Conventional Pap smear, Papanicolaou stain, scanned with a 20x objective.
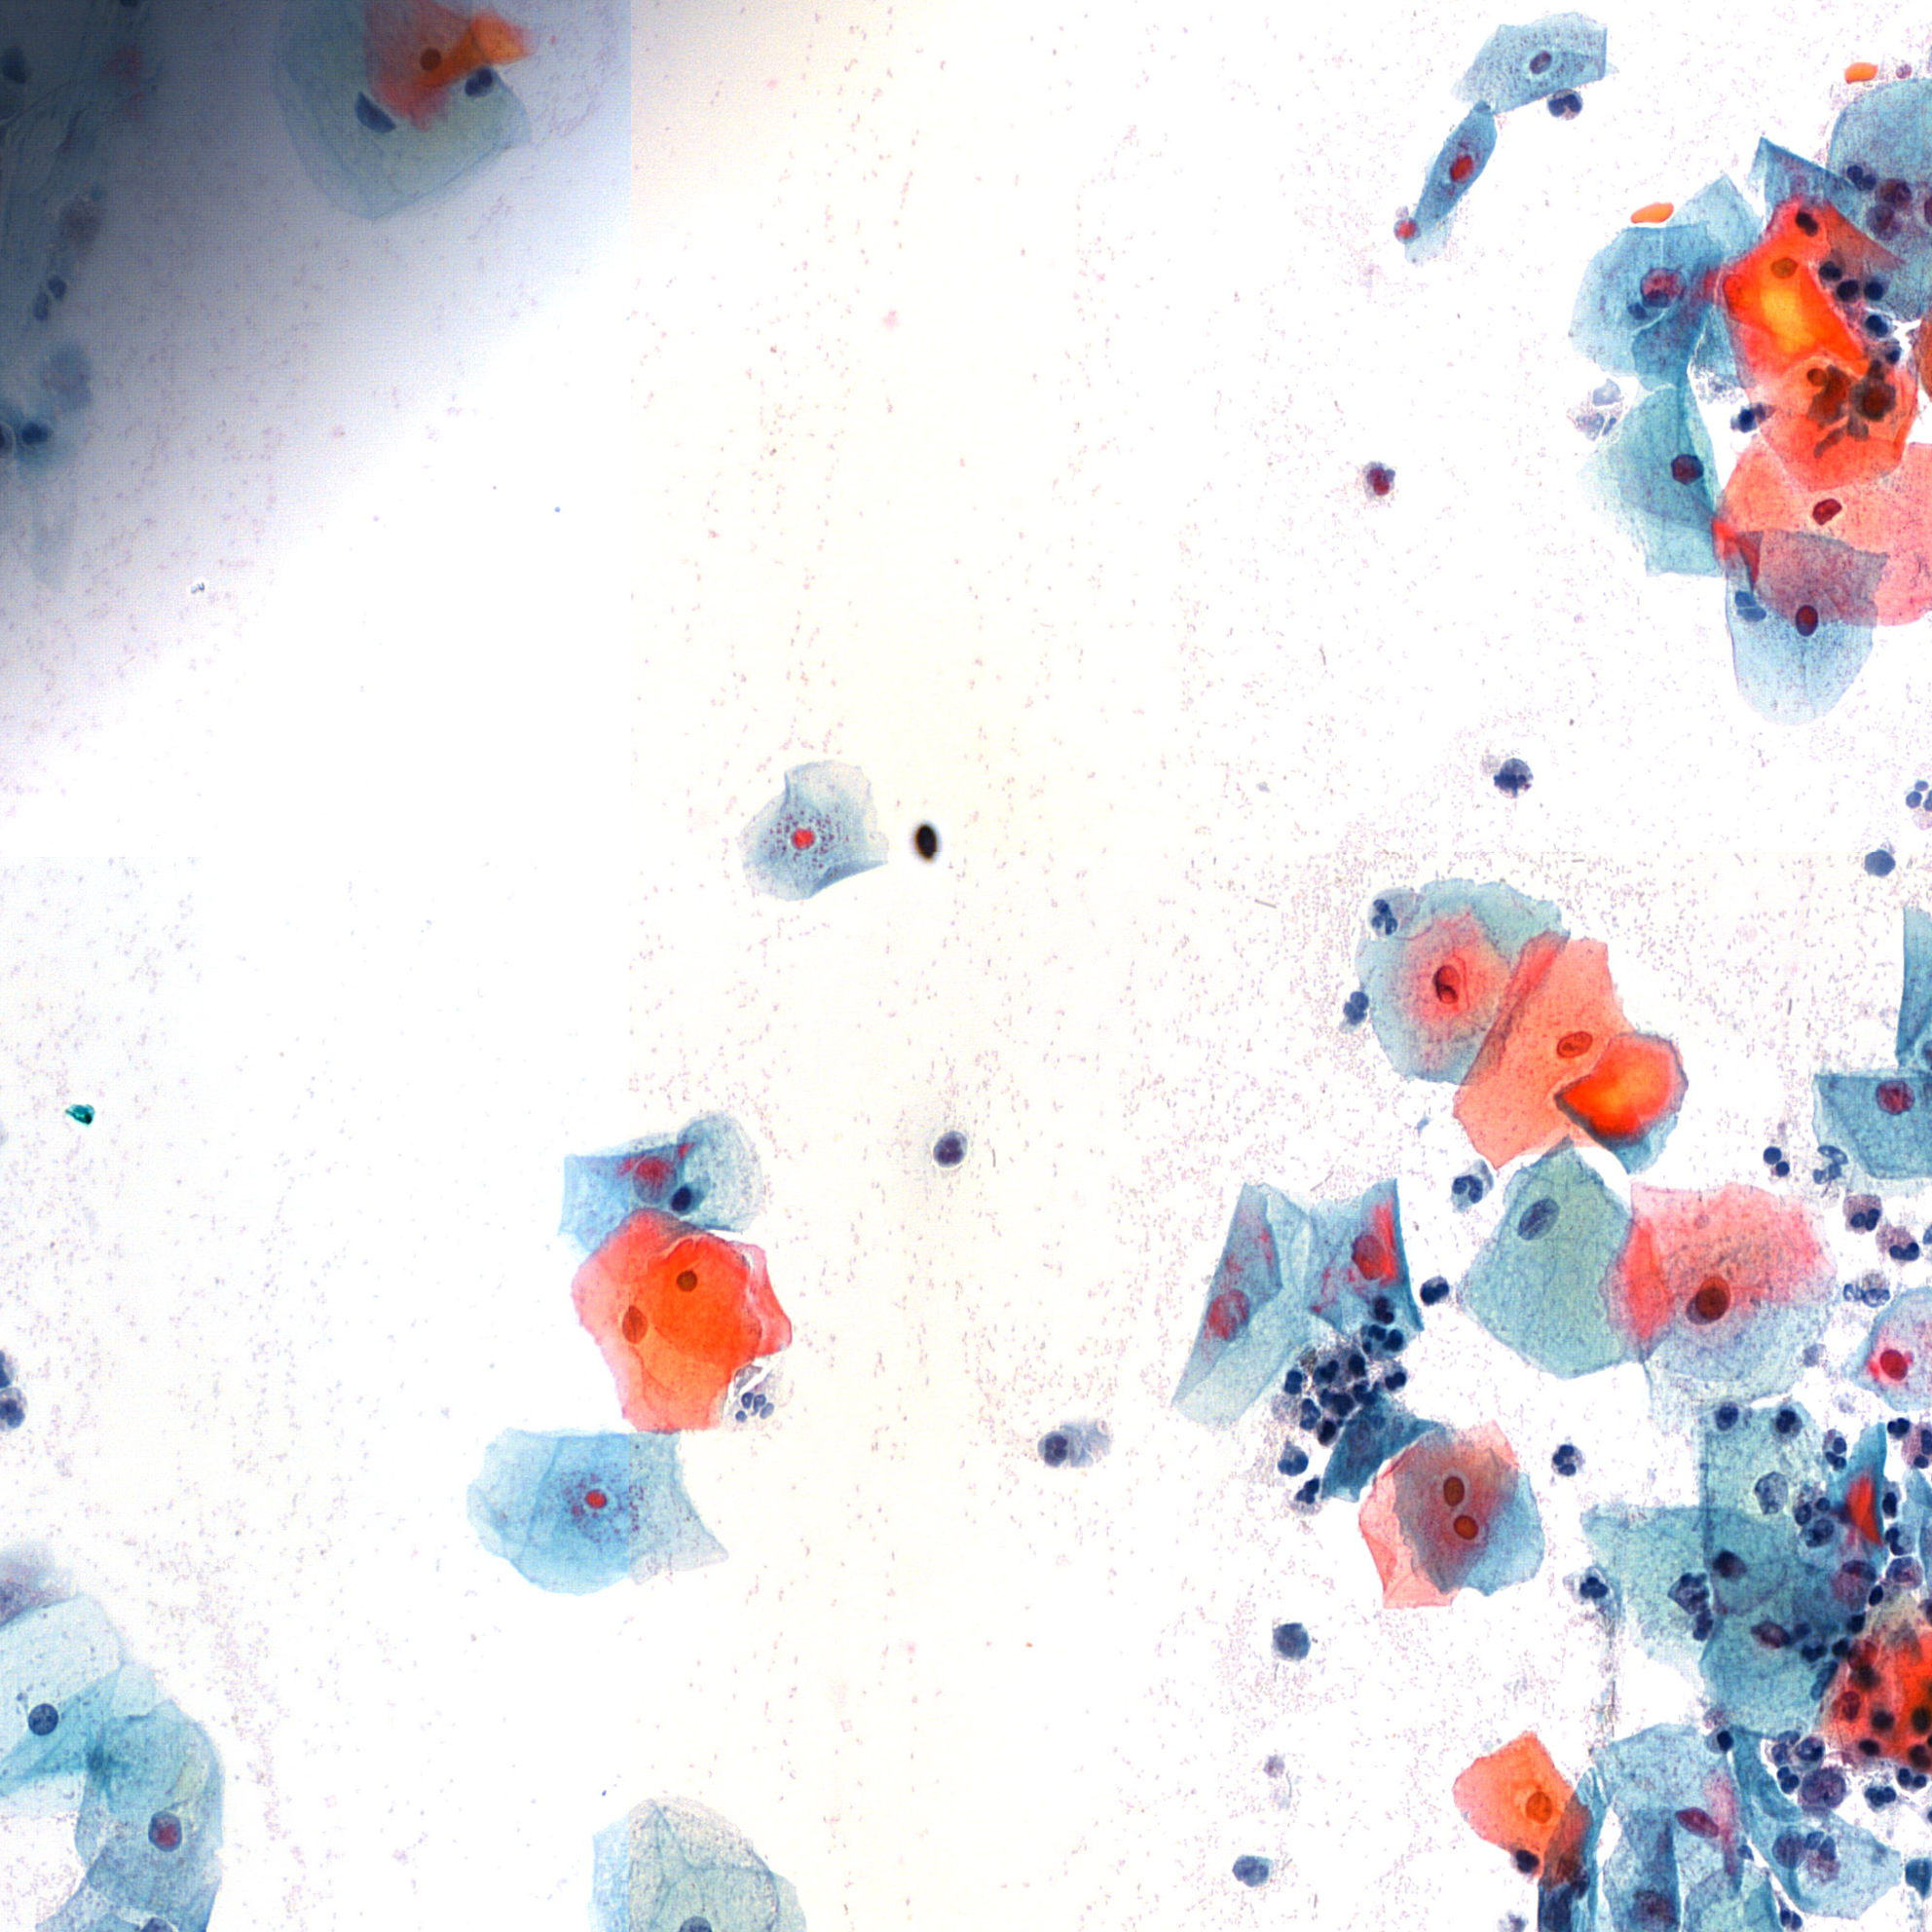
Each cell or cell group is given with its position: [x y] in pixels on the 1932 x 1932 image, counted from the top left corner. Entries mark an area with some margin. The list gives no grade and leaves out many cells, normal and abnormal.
1. Normal cells (NILM): [1541 49]
2. Normal cells (NILM): [1526 1030]
3. Normal cells (NILM): [1878 1129]
4. Normal cells (NILM): [1427 1494]
5. Normal cells (NILM): [585 1511]
6. Normal cells (NILM): [149 1764]
7. Normal cells (NILM): [1685 1764]
8. Normal cells (NILM): [1523 1814]
9. Normal cells (NILM): [1861 1883]